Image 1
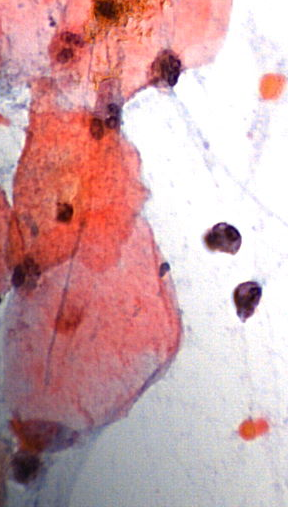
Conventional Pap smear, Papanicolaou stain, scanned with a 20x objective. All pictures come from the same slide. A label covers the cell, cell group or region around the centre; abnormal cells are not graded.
Negative for intraepithelial lesion or malignancy (NILM).
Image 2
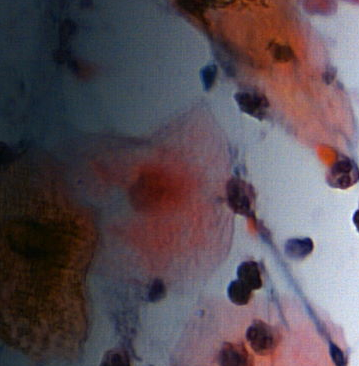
Read as negative for intraepithelial lesion or malignancy (NILM).